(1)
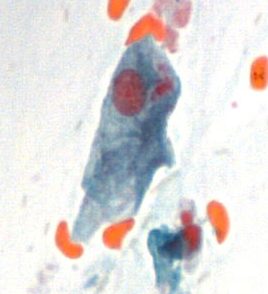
Conventional Pap smear, Papanicolaou stain, scanned with a 20x objective.
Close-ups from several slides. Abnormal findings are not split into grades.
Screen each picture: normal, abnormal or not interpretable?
Classified as normal cells (NILM).
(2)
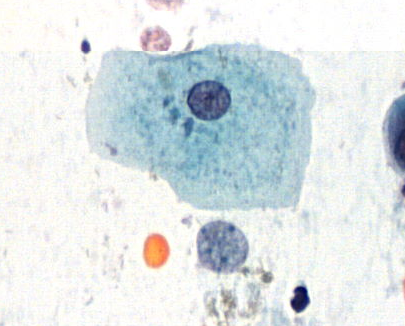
Seen here: normal cells (NILM).
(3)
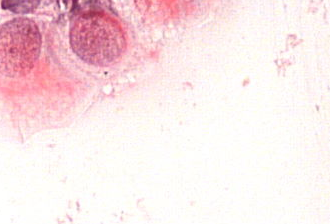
Seen here: abnormal cells (epithelial cell abnormality).
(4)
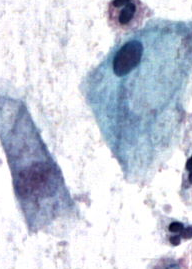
Unsuitable for assessment.
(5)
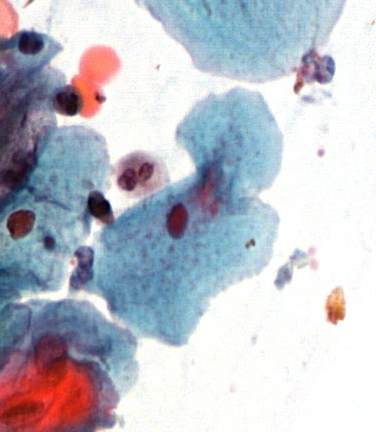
Seen here: normal cells (NILM).
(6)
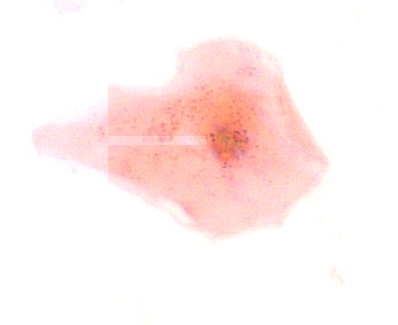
Classified as unsuitable for assessment.